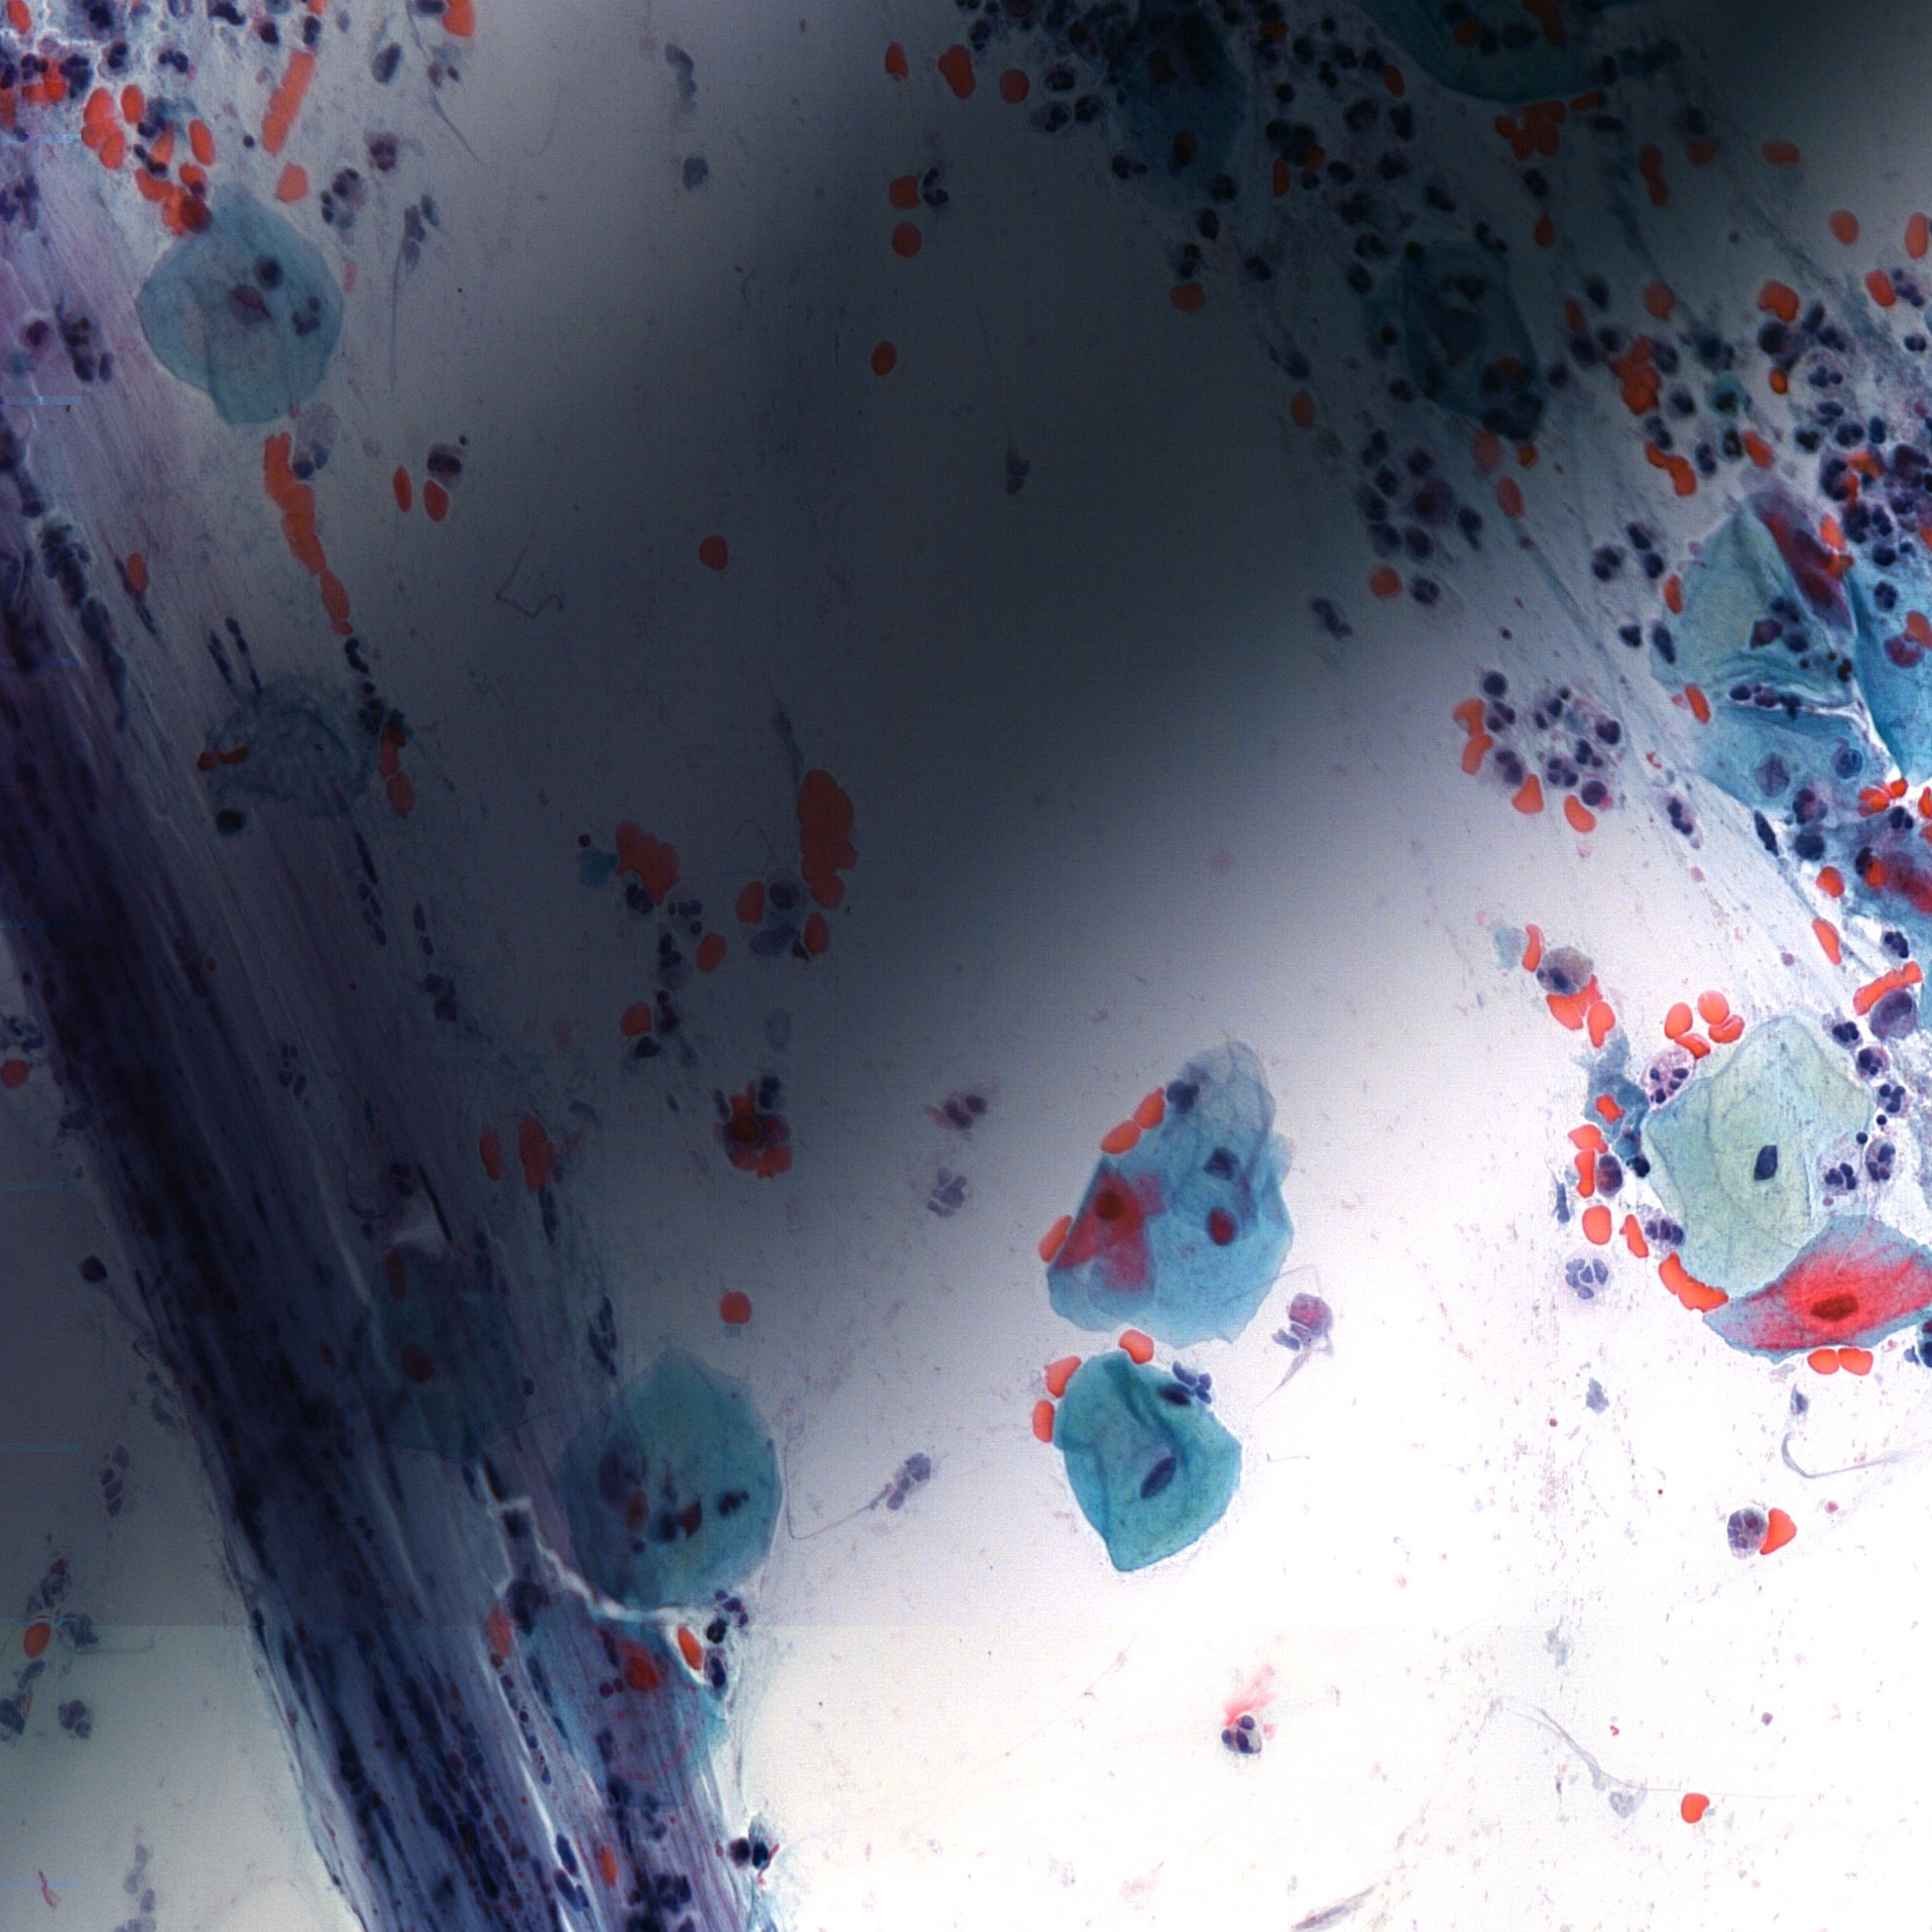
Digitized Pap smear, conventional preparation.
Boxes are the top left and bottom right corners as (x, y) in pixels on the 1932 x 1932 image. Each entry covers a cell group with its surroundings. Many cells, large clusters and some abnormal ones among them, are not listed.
Normal cells (NILM) at (47, 102), (434, 503)
Normal cells (NILM) at (948, 985), (1373, 1428)
Epithelial cell abnormality at (1646, 1168), (1932, 1457)